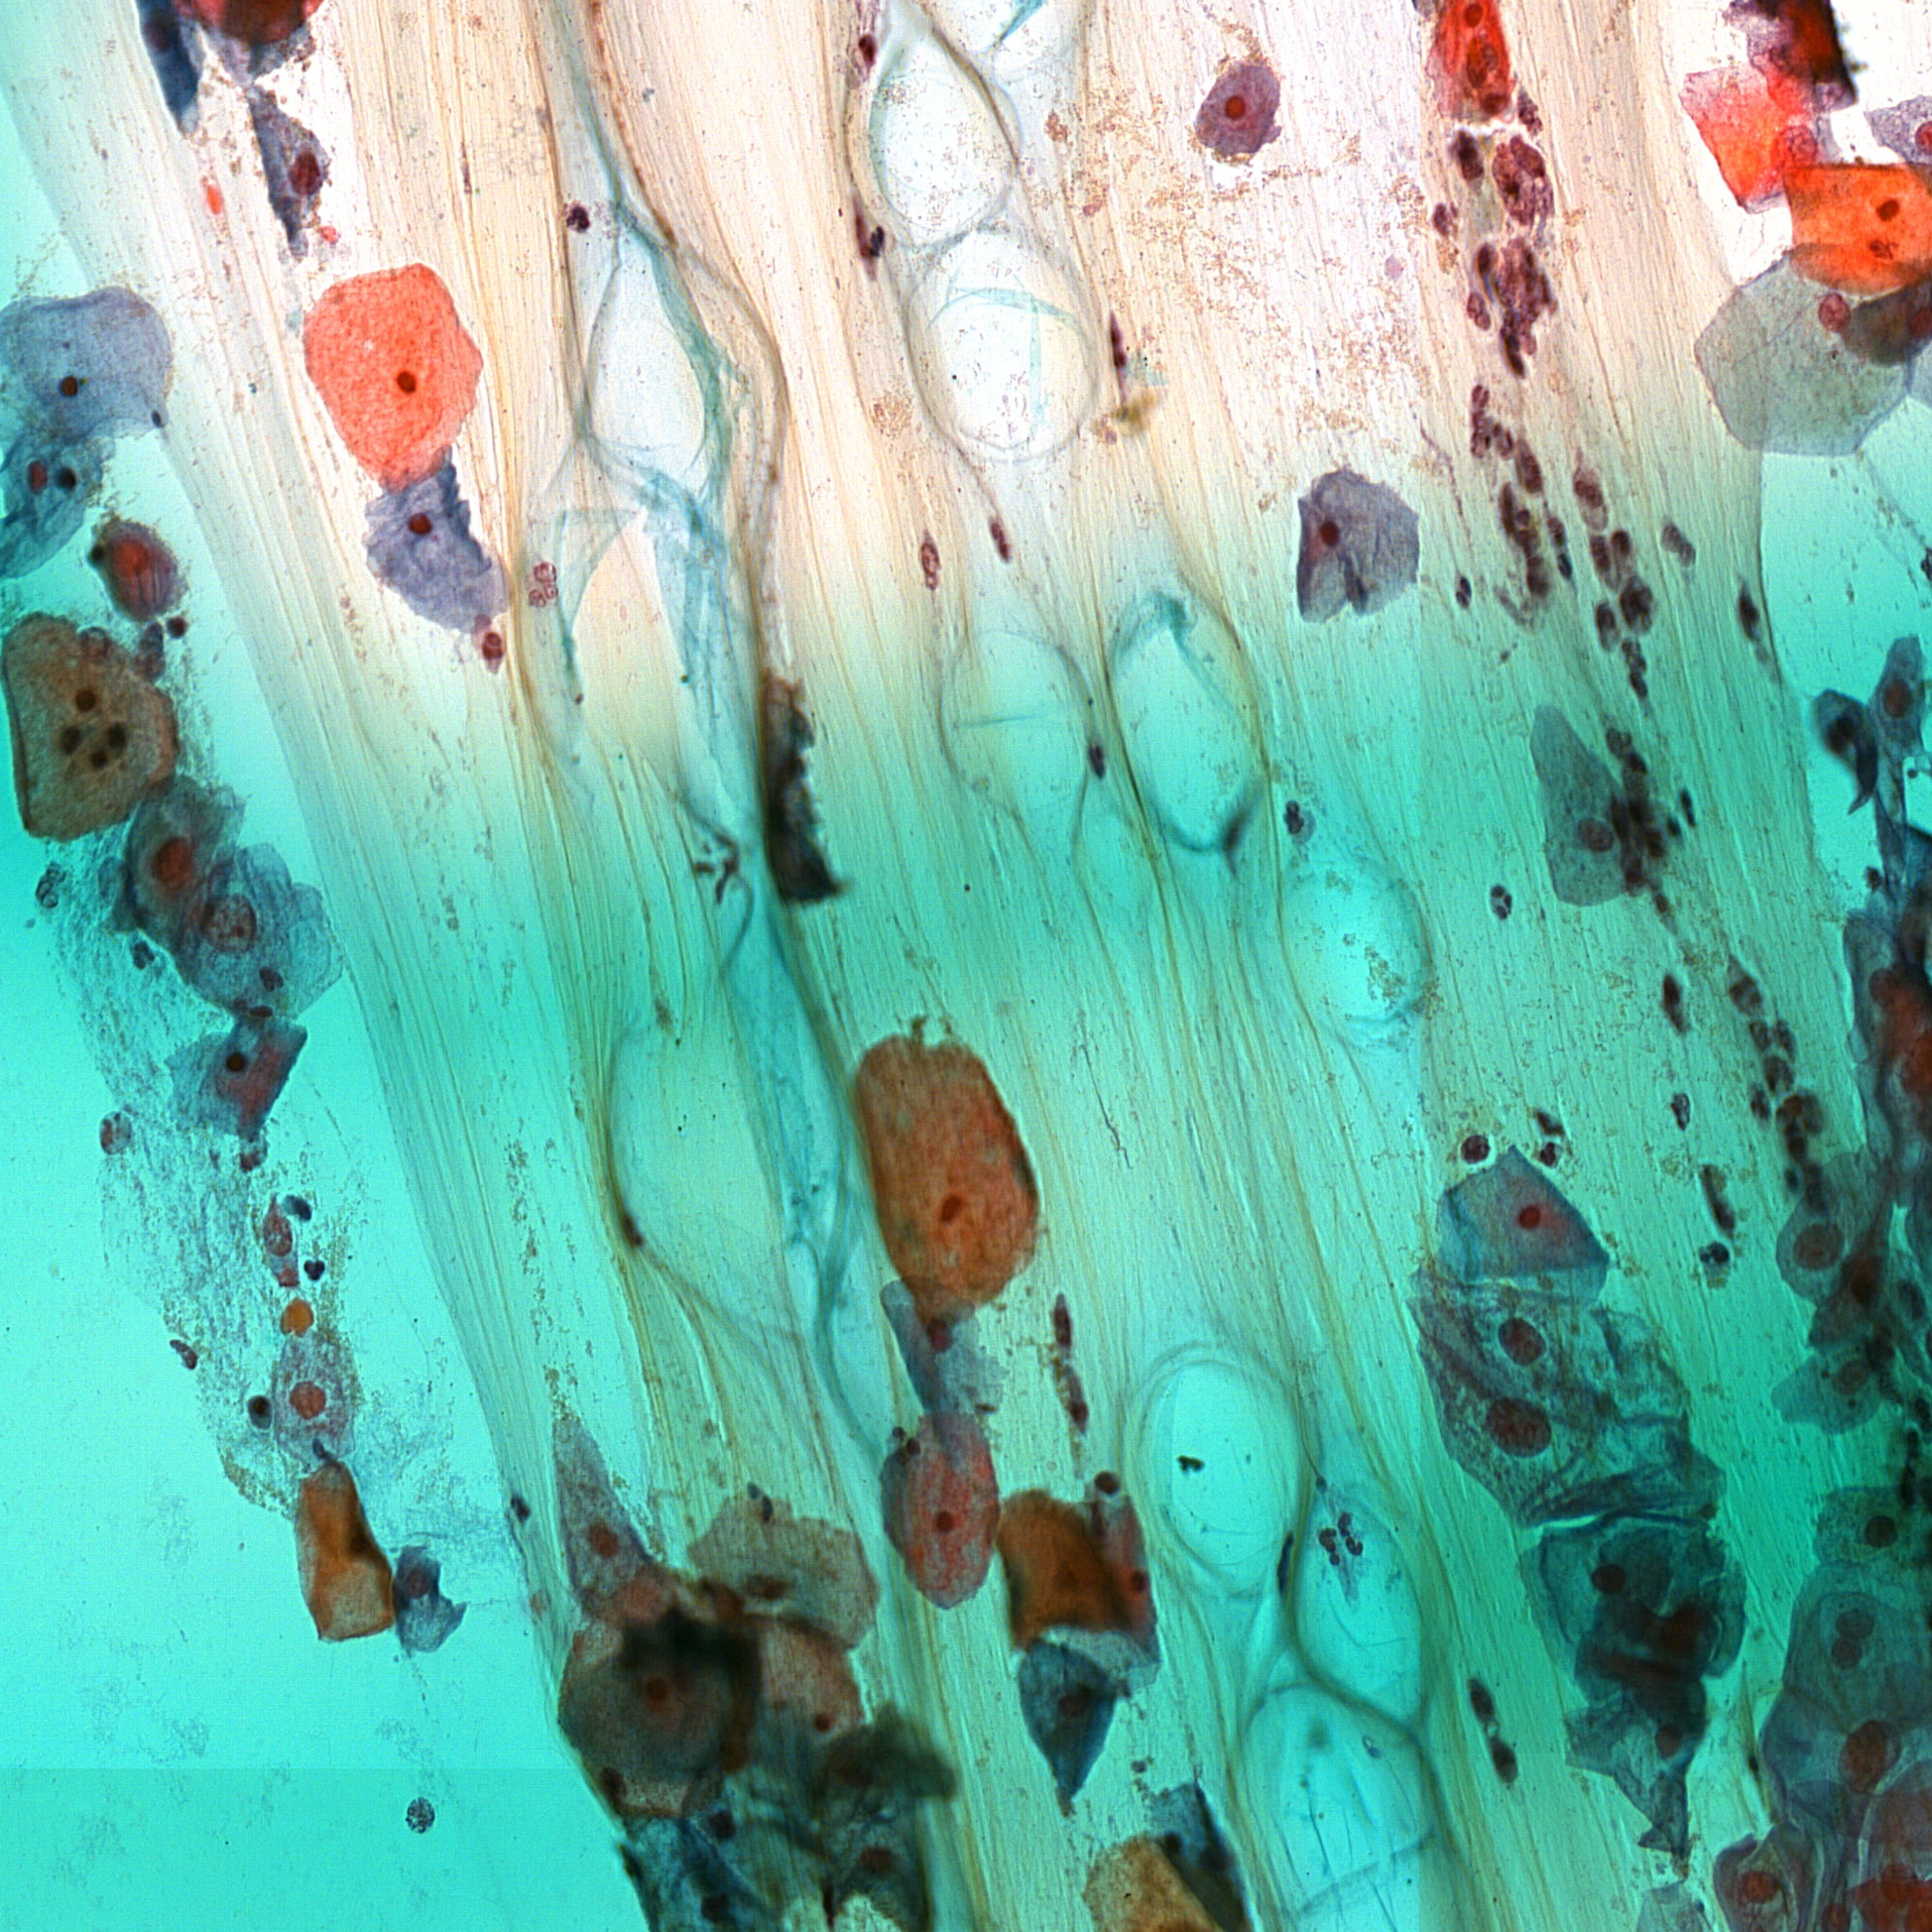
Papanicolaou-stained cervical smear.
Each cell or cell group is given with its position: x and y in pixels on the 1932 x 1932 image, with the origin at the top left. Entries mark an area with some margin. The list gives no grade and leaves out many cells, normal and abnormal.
- x=393, y=383: negative for intraepithelial lesion or malignancy (NILM)
- x=1724, y=1241: epithelial cell abnormality
- x=1589, y=1258: epithelial cell abnormality
- x=1810, y=1739: epithelial cell abnormality